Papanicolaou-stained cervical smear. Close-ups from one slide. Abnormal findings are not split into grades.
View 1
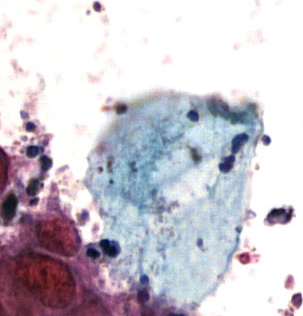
{"screening_result": "abnormal cells (epithelial cell abnormality)"}
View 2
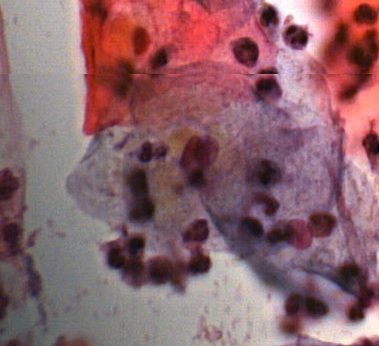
{"screening_result": "normal cells (NILM)"}
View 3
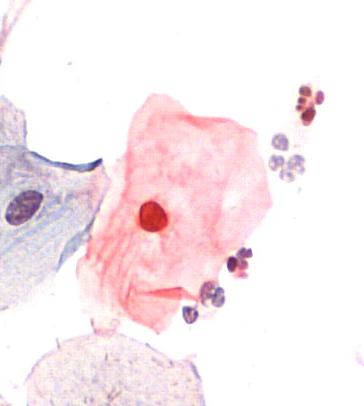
{"screening_result": "normal cells (NILM)"}
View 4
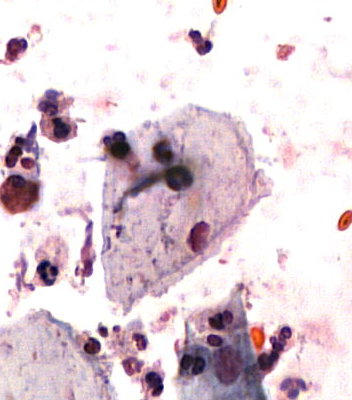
{"screening_result": "normal cells (NILM)"}
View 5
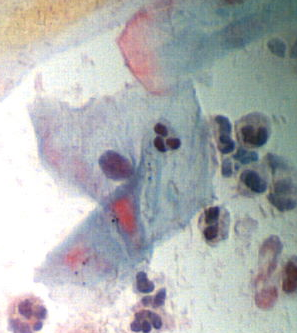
{"screening_result": "normal cells (NILM)"}
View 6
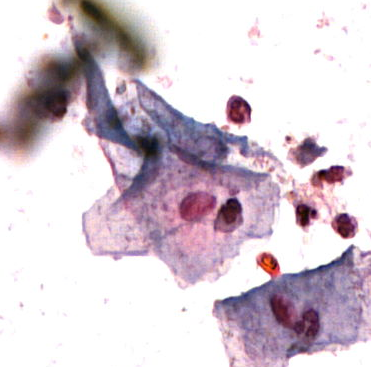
{"screening_result": "normal cells (NILM)"}